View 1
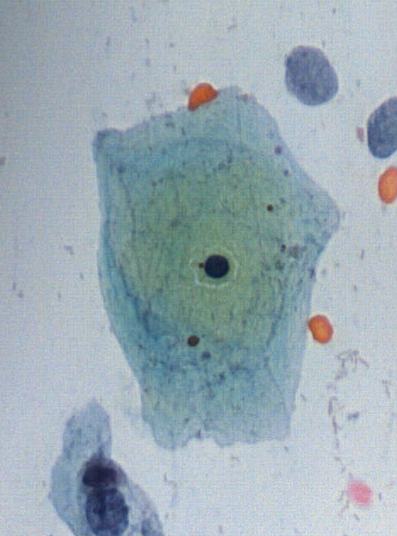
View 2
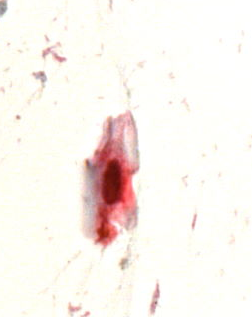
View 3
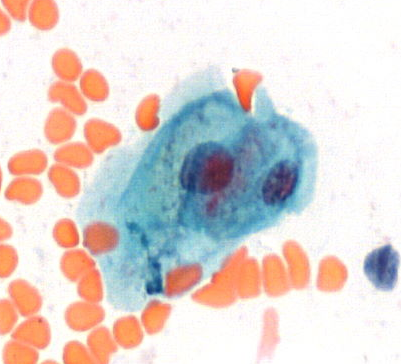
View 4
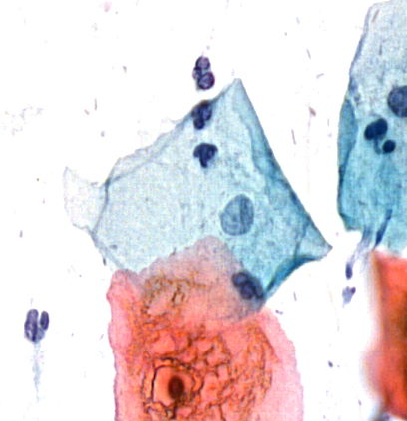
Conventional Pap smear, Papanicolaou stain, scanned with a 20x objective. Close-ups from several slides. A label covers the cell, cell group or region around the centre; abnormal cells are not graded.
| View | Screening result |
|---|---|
| 1 | normal cells (NILM) |
| 2 | abnormal cells (epithelial cell abnormality) |
| 3 | abnormal cells (epithelial cell abnormality) |
| 4 | normal cells (NILM) |